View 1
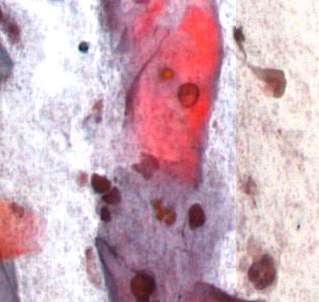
Conventional Pap smear, Papanicolaou stain, scanned with a 20x objective.
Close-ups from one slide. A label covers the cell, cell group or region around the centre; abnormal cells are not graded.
Interpretation: normal, NILM.
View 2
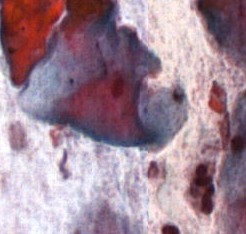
Read as unsuitable for assessment.